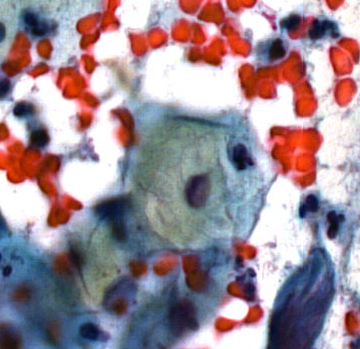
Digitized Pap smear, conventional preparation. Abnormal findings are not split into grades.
{"screening_result": "normal cells (NILM)"}